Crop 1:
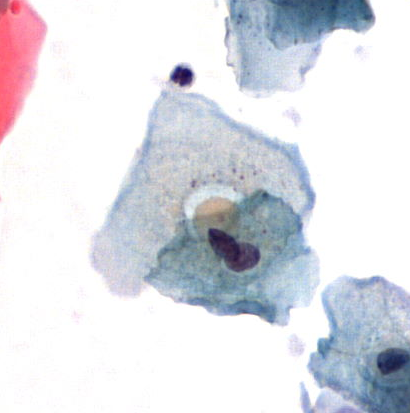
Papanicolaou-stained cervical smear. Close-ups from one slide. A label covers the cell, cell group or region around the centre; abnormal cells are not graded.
Read as normal, NILM.
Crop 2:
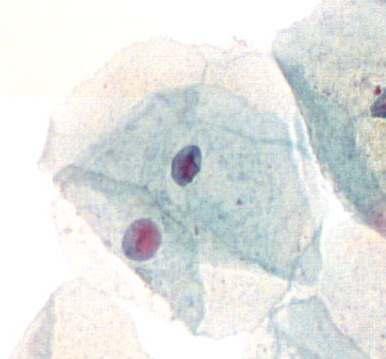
Read as normal, NILM.
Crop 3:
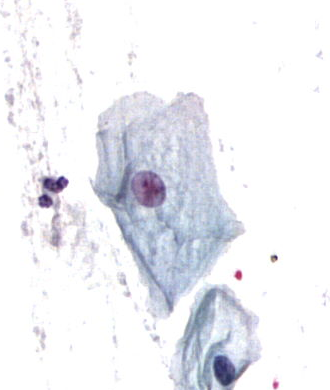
Read as normal, NILM.
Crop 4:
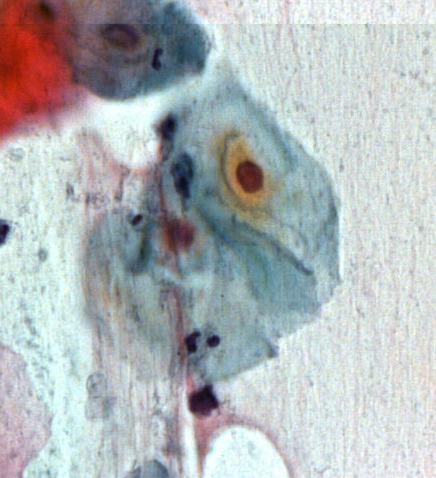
Interpretation: normal, NILM.
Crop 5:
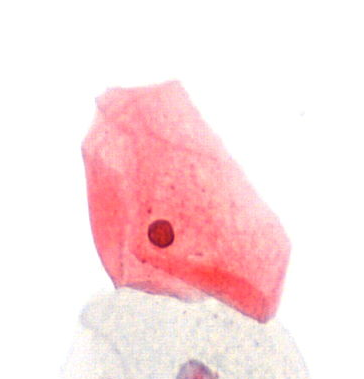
Classified as normal, NILM.
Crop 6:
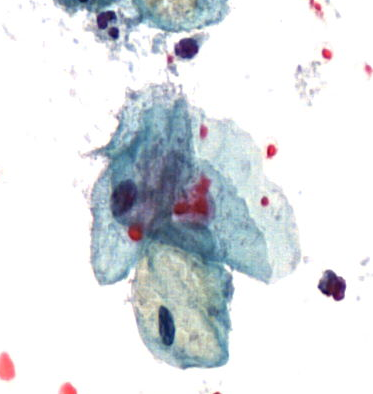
Classified as normal, NILM.
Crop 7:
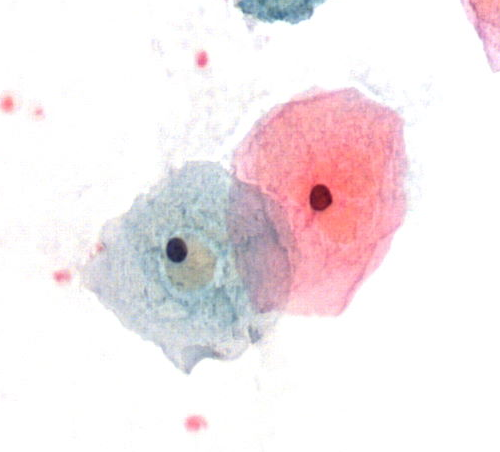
Seen here: normal, NILM.
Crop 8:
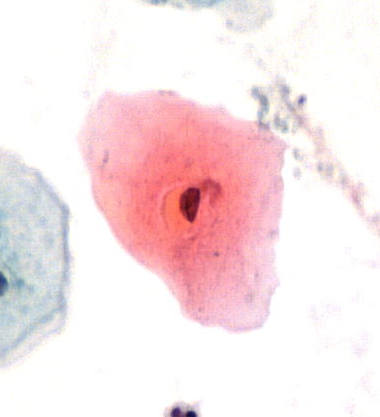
Interpretation: normal, NILM.